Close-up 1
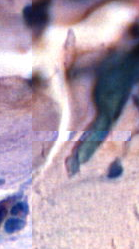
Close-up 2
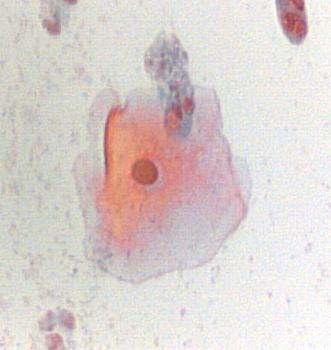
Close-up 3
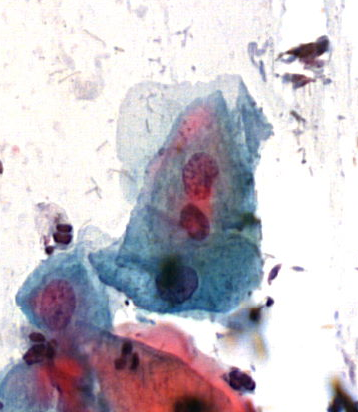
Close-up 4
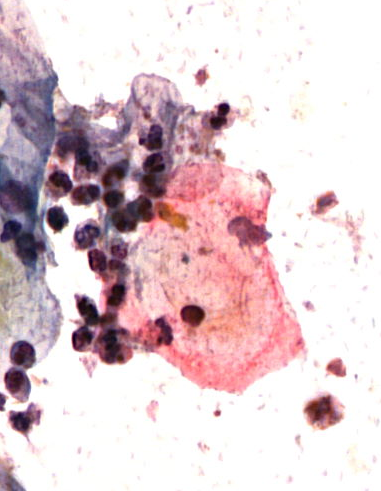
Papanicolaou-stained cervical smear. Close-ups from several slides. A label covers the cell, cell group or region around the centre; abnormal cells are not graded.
Close-up 1: unsuitable for assessment
Close-up 2: normal cells (NILM)
Close-up 3: normal cells (NILM)
Close-up 4: normal cells (NILM)